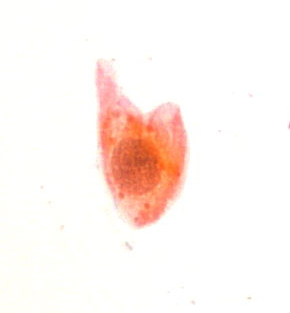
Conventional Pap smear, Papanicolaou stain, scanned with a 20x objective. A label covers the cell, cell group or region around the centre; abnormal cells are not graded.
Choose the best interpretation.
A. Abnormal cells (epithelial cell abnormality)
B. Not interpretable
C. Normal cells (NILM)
A. Abnormal cells (epithelial cell abnormality)